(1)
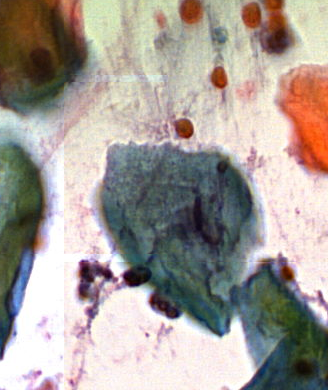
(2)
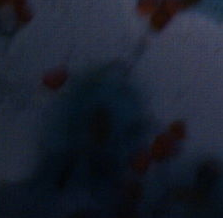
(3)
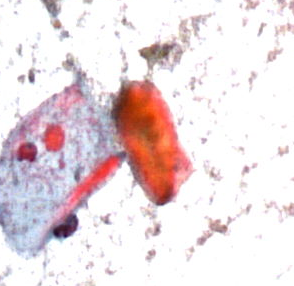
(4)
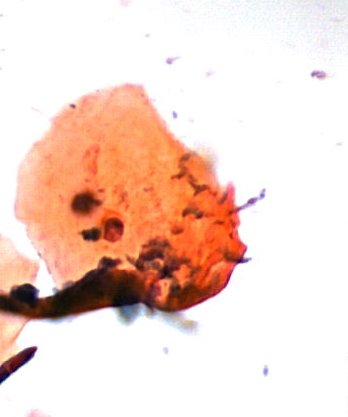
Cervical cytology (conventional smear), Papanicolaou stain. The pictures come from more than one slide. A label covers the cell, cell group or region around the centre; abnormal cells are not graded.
Image 1: normal, NILM
Image 2: unsuitable for assessment
Image 3: normal, NILM
Image 4: normal, NILM